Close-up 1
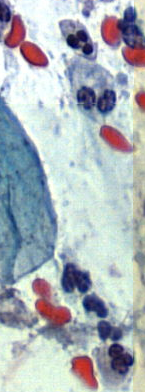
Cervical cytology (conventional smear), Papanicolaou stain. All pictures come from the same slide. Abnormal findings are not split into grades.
Unsuitable for assessment.
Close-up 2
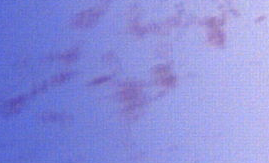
Read as unsuitable for assessment.
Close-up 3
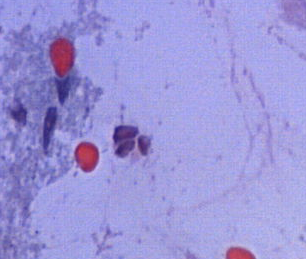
Unsuitable for assessment.